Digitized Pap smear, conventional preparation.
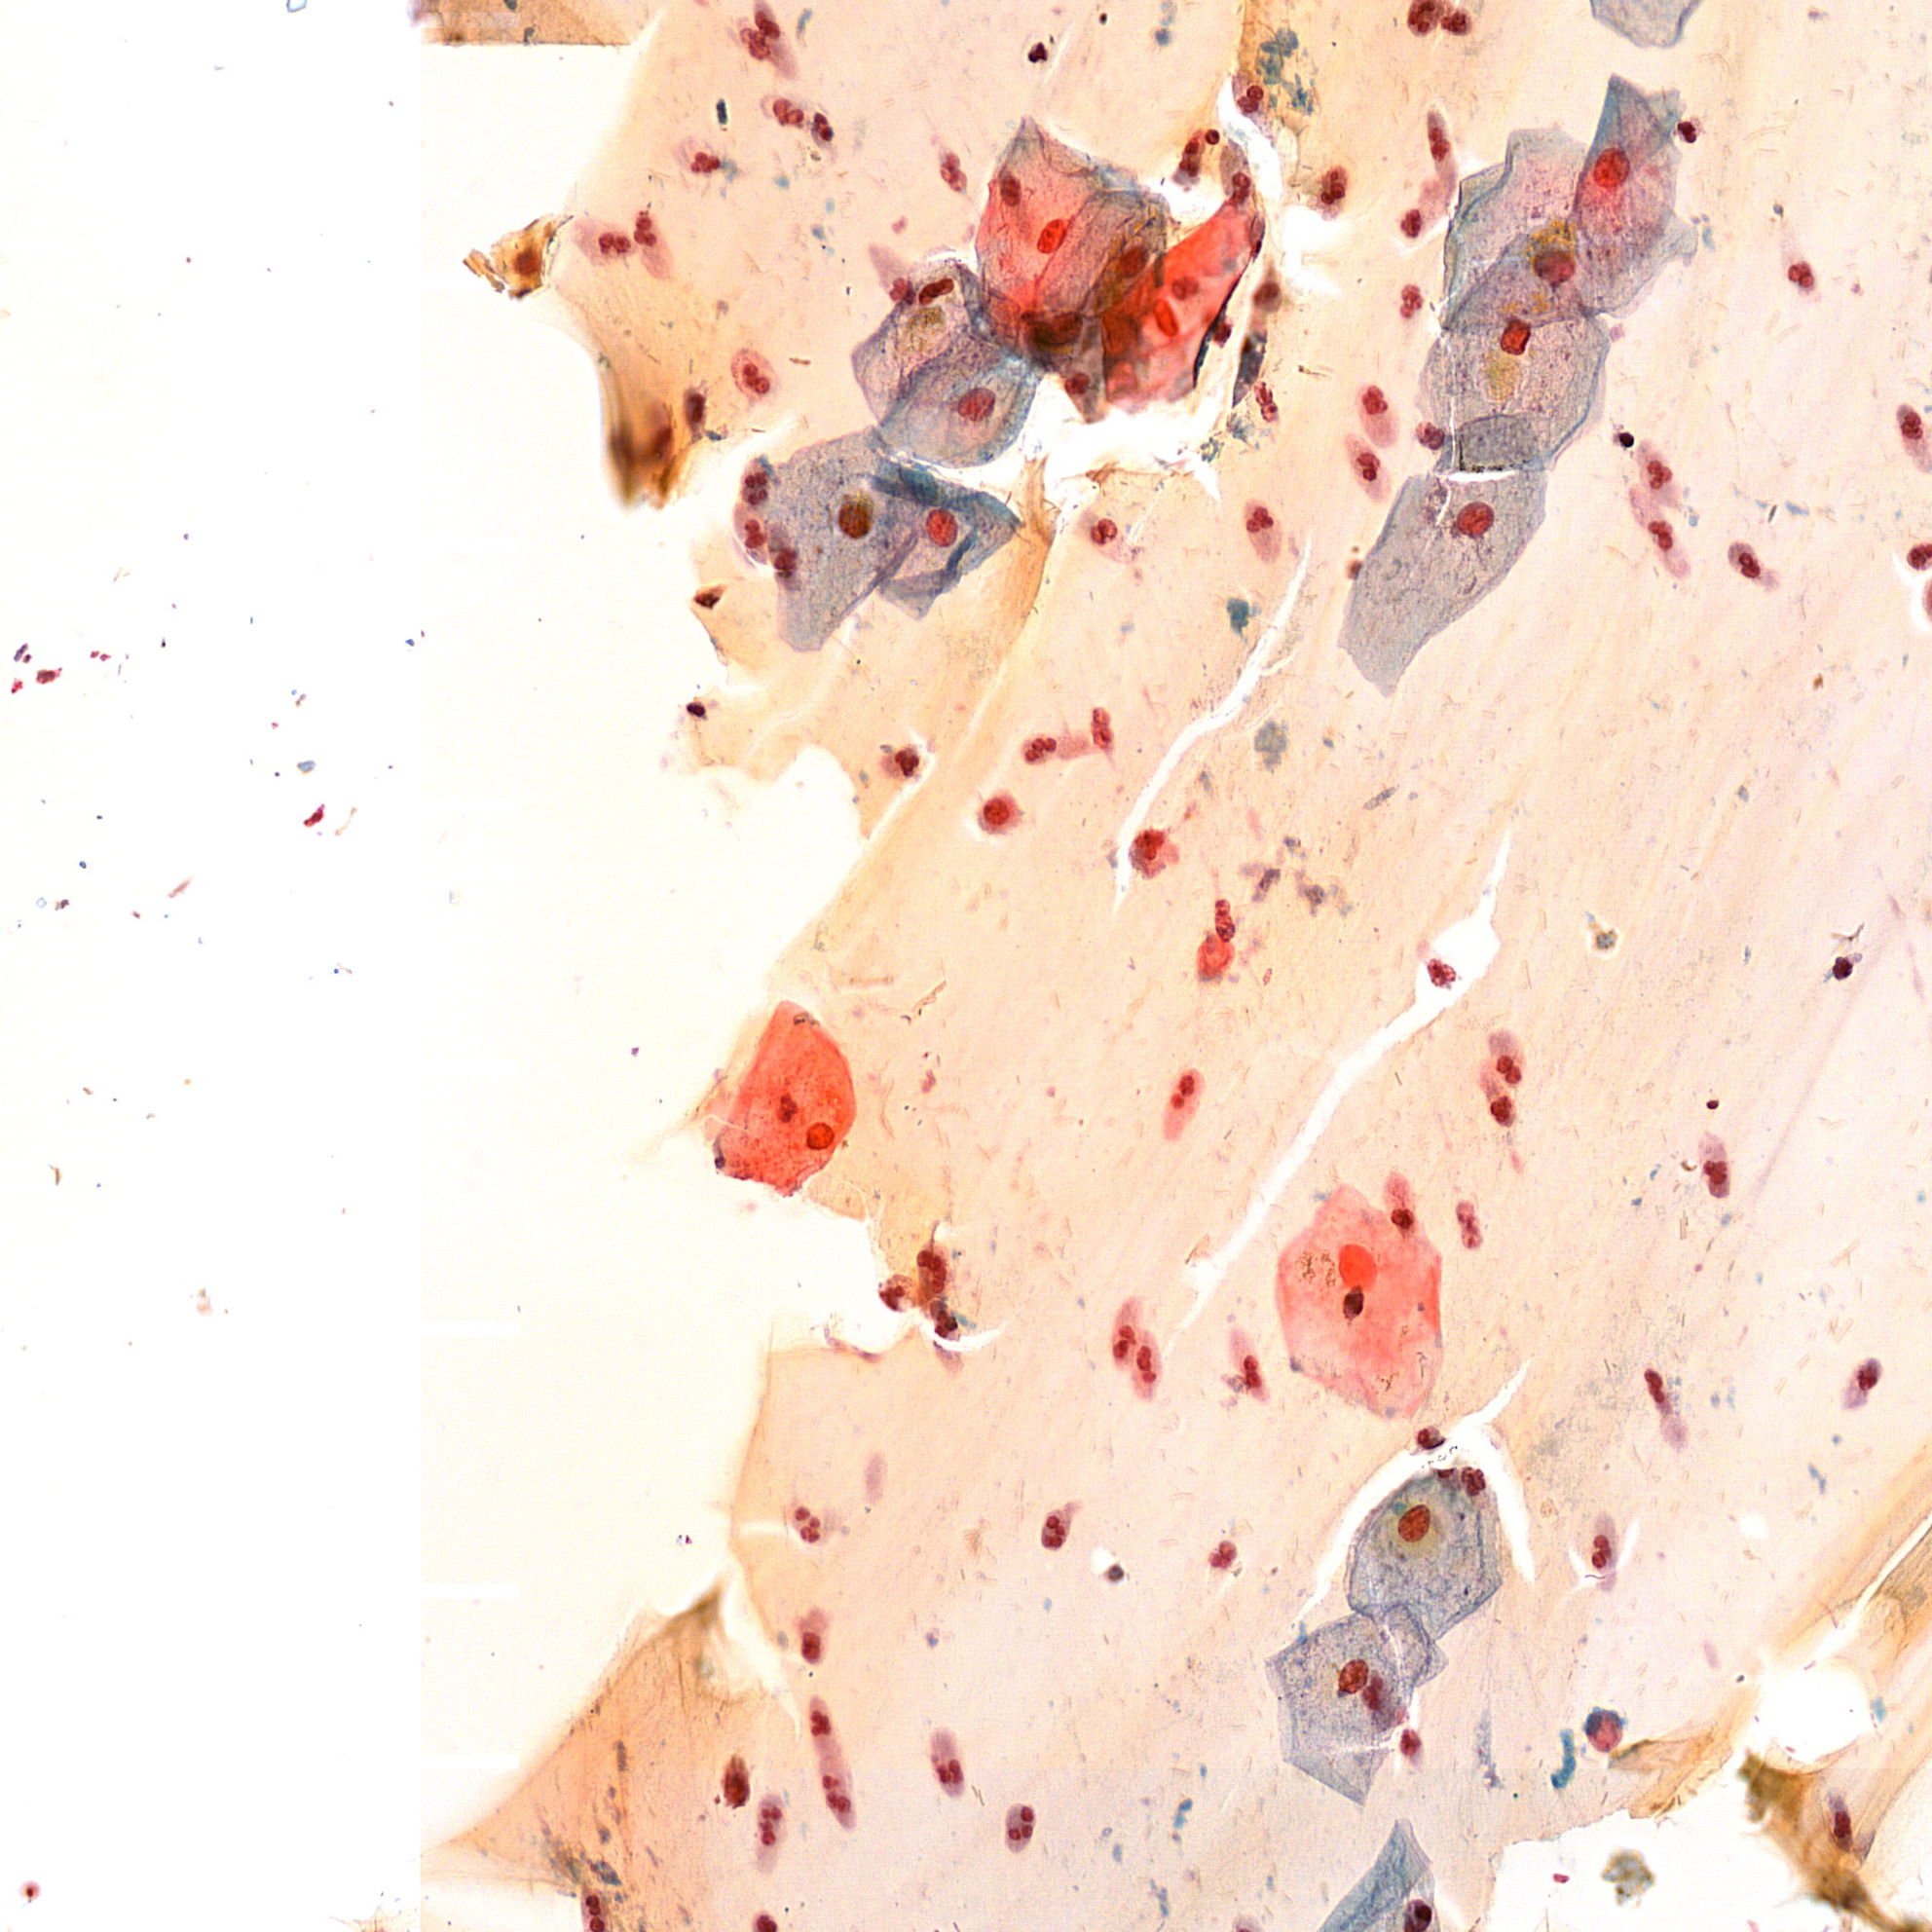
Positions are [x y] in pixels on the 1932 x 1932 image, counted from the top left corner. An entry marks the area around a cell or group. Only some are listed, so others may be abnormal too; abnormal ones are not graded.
No epithelial abnormality (NILM) at [762 562]
No epithelial abnormality (NILM) at [785 1103]
No epithelial abnormality (NILM) at [1410 1319]